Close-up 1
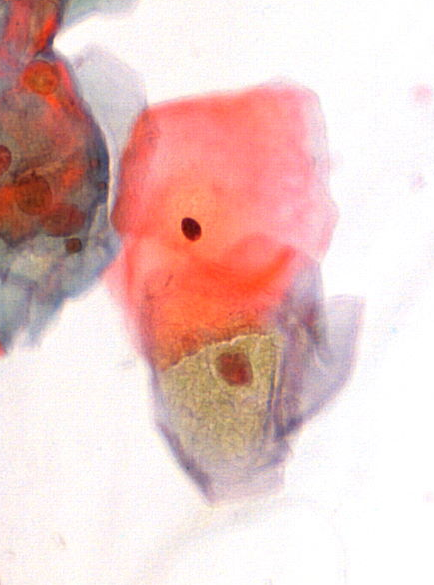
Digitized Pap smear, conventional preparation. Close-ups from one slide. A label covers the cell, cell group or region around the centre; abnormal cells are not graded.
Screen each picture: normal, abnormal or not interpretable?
Seen here: normal, NILM.
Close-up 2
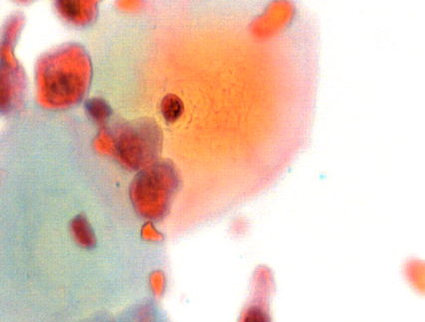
Classified as normal, NILM.
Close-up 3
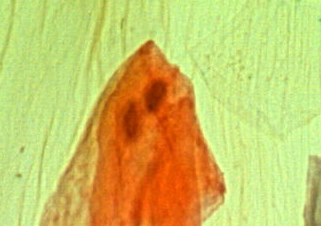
Read as unsuitable for assessment.
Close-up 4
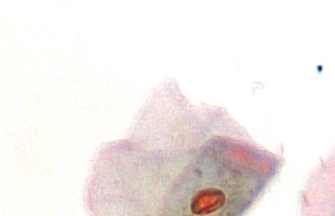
Read as normal, NILM.
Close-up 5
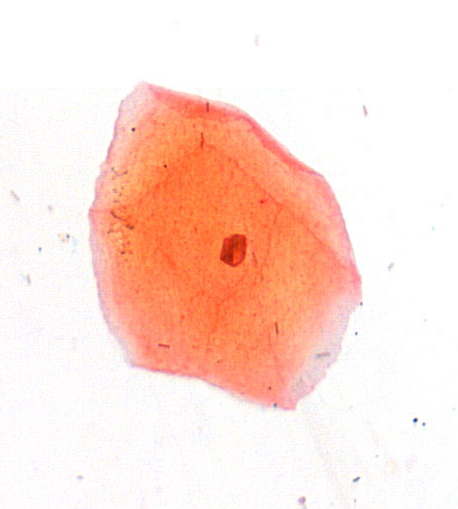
Classified as normal, NILM.